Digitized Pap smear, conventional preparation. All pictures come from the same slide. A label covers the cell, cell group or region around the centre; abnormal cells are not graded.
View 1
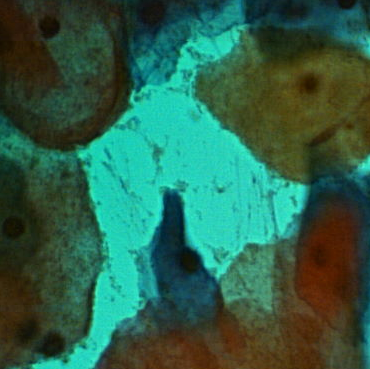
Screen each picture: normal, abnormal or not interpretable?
Read as negative for intraepithelial lesion or malignancy (NILM).
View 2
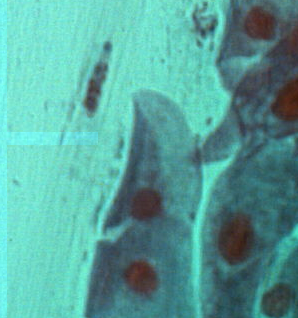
Negative for intraepithelial lesion or malignancy (NILM).
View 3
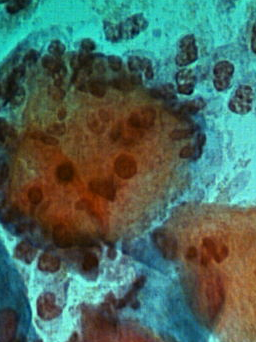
Classified as negative for intraepithelial lesion or malignancy (NILM).
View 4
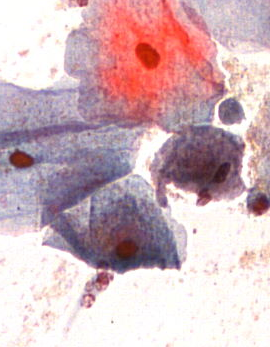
Read as negative for intraepithelial lesion or malignancy (NILM).
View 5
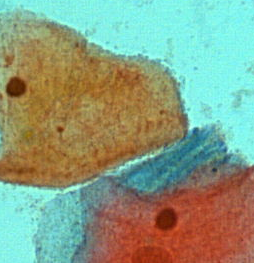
Read as negative for intraepithelial lesion or malignancy (NILM).
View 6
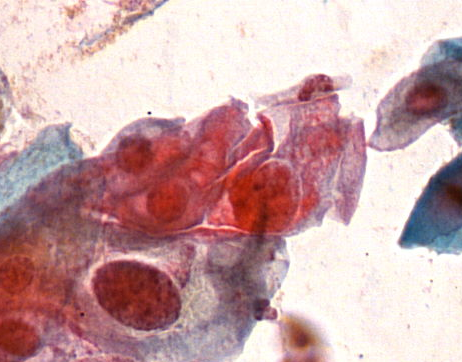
Read as epithelial cell abnormality.